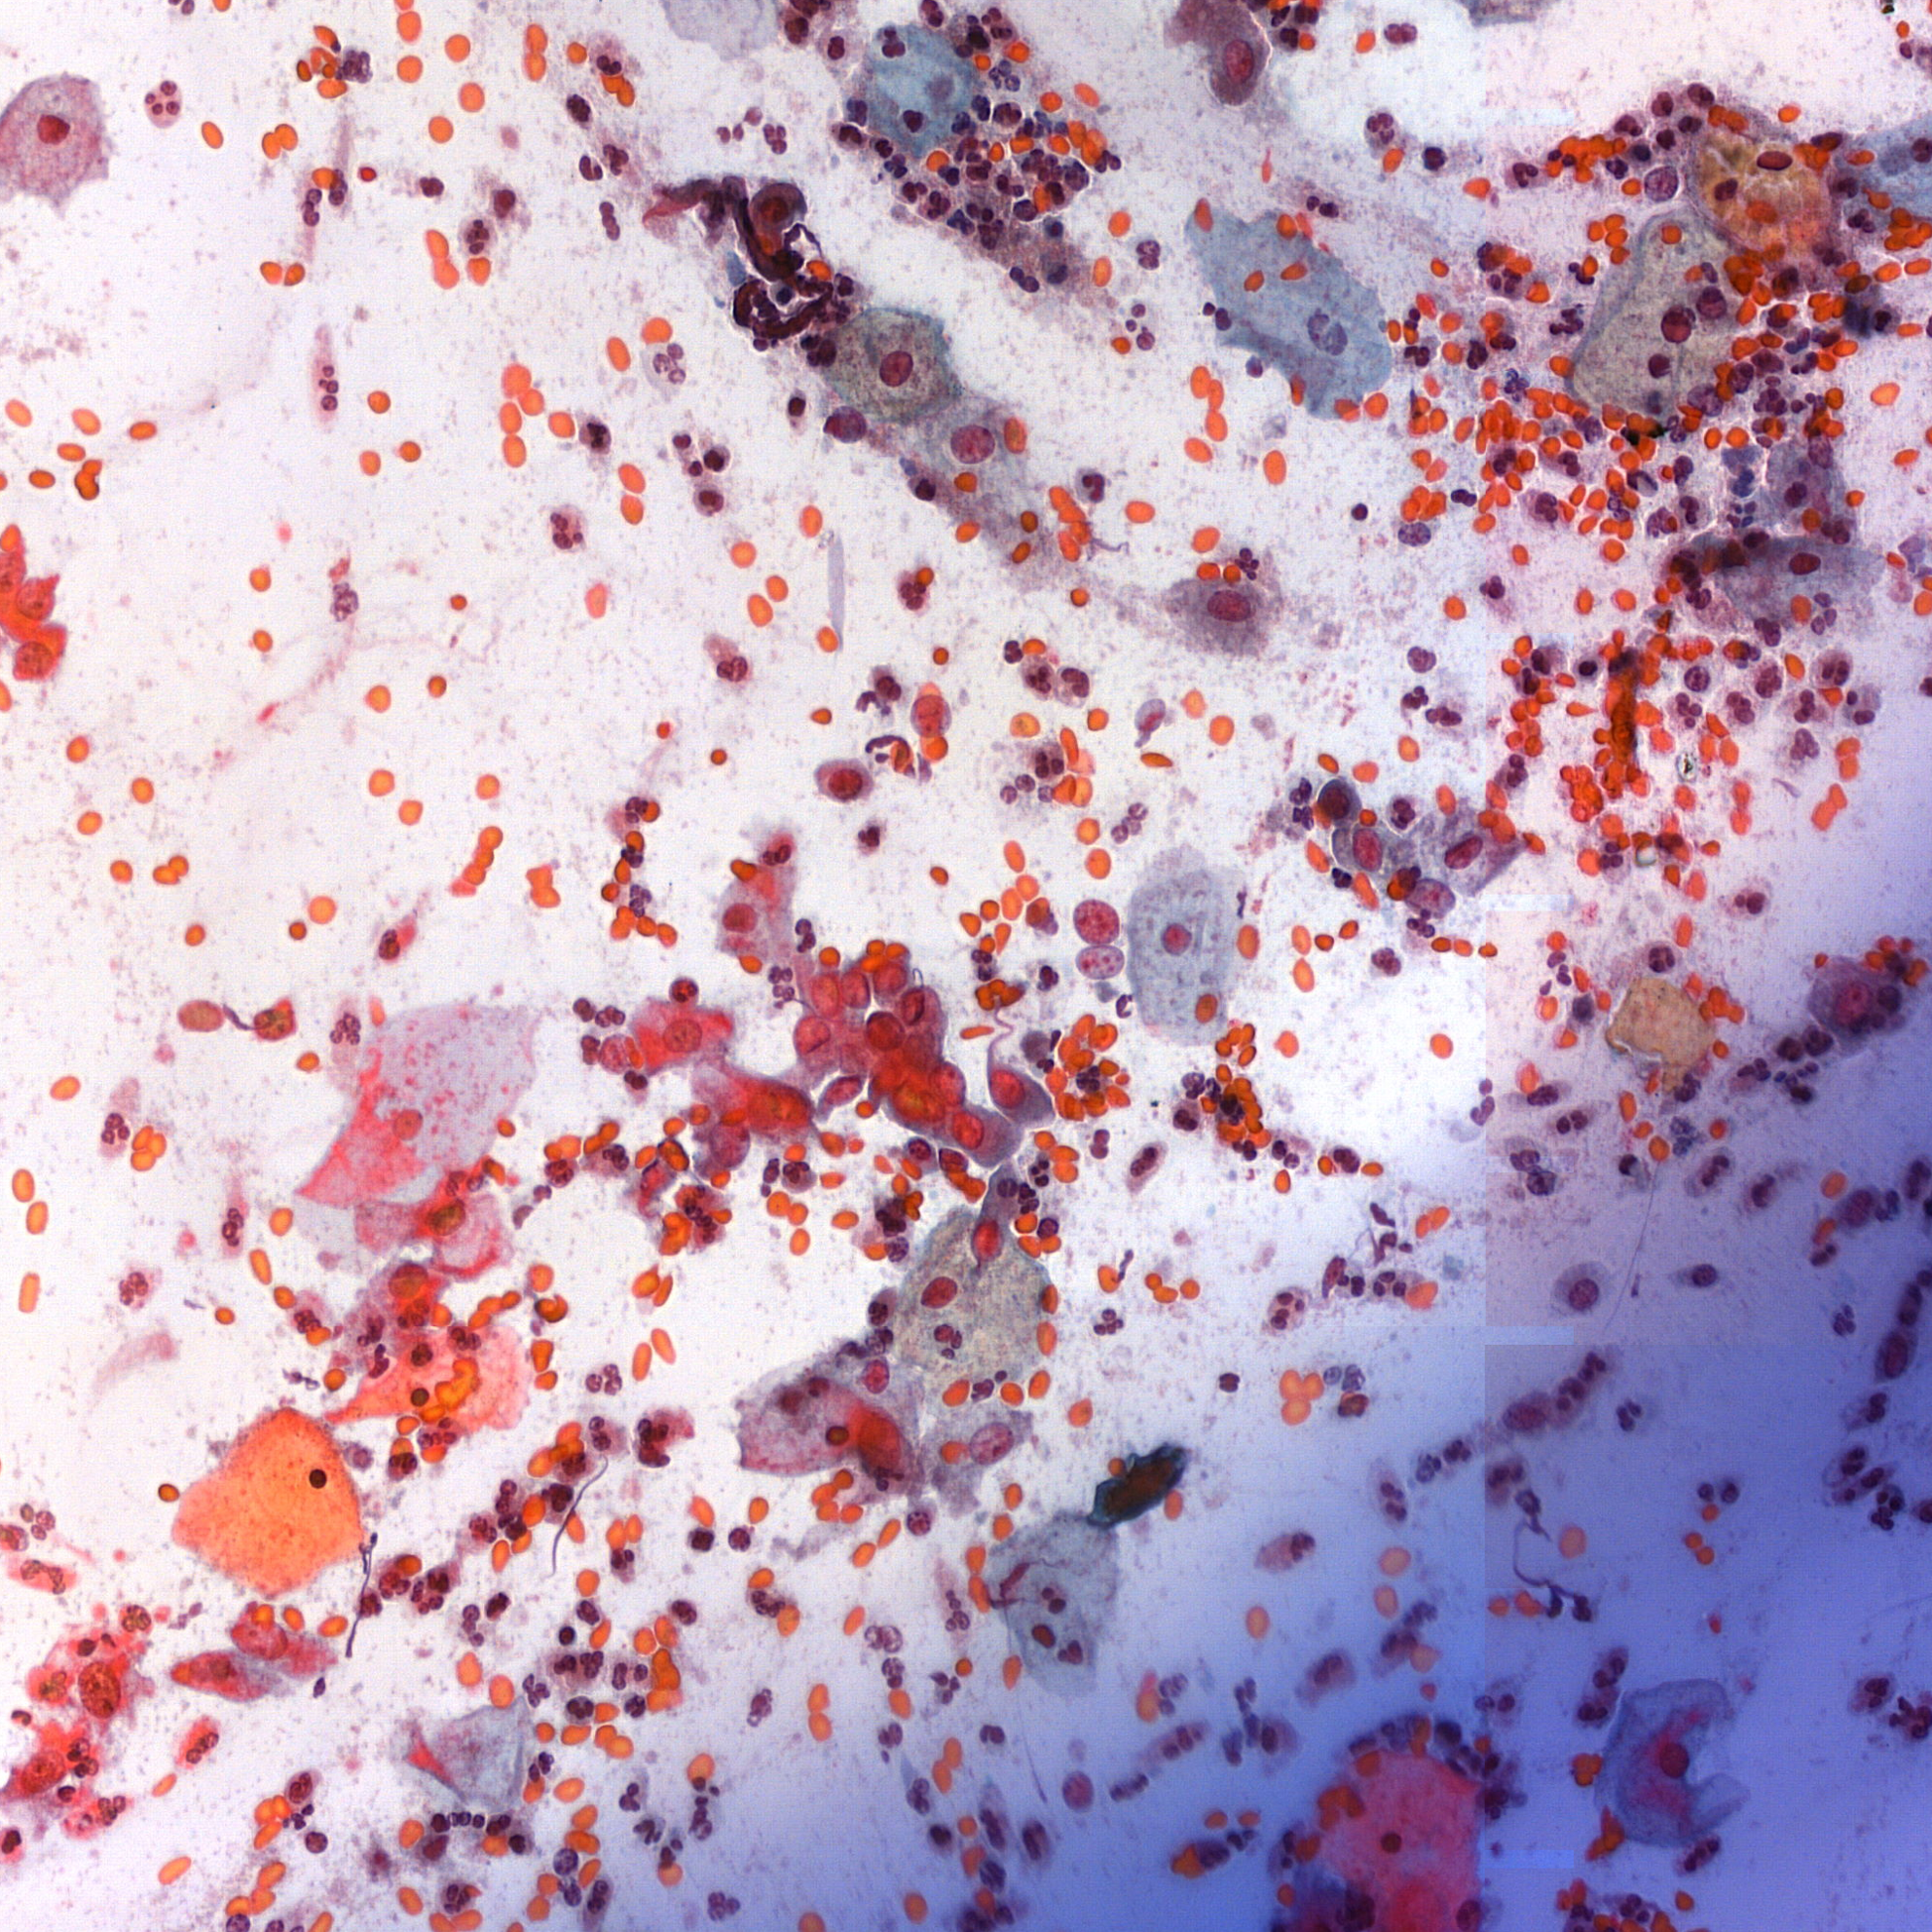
Conventional Pap smear, Papanicolaou stain, scanned with a 20x objective.
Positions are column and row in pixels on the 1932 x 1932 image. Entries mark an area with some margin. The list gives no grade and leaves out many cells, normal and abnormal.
Not interpretable at column 915, row 83
Normal cells (NILM) at column 1323, row 336
Abnormal epithelial cells at column 869, row 377
Normal cells (NILM) at column 1567, row 427
Not interpretable at column 33, row 589
Normal cells (NILM) at column 463, row 1065
Normal cells (NILM) at column 1090, row 1069
Normal cells (NILM) at column 906, row 1089
Not interpretable at column 1241, row 1125
Normal cells (NILM) at column 816, row 1429
Normal cells (NILM) at column 280, row 1486